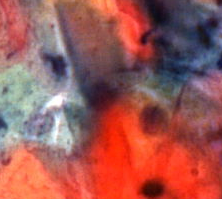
Digitized Pap smear, conventional preparation.
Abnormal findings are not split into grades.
{"screening_result": "not interpretable"}